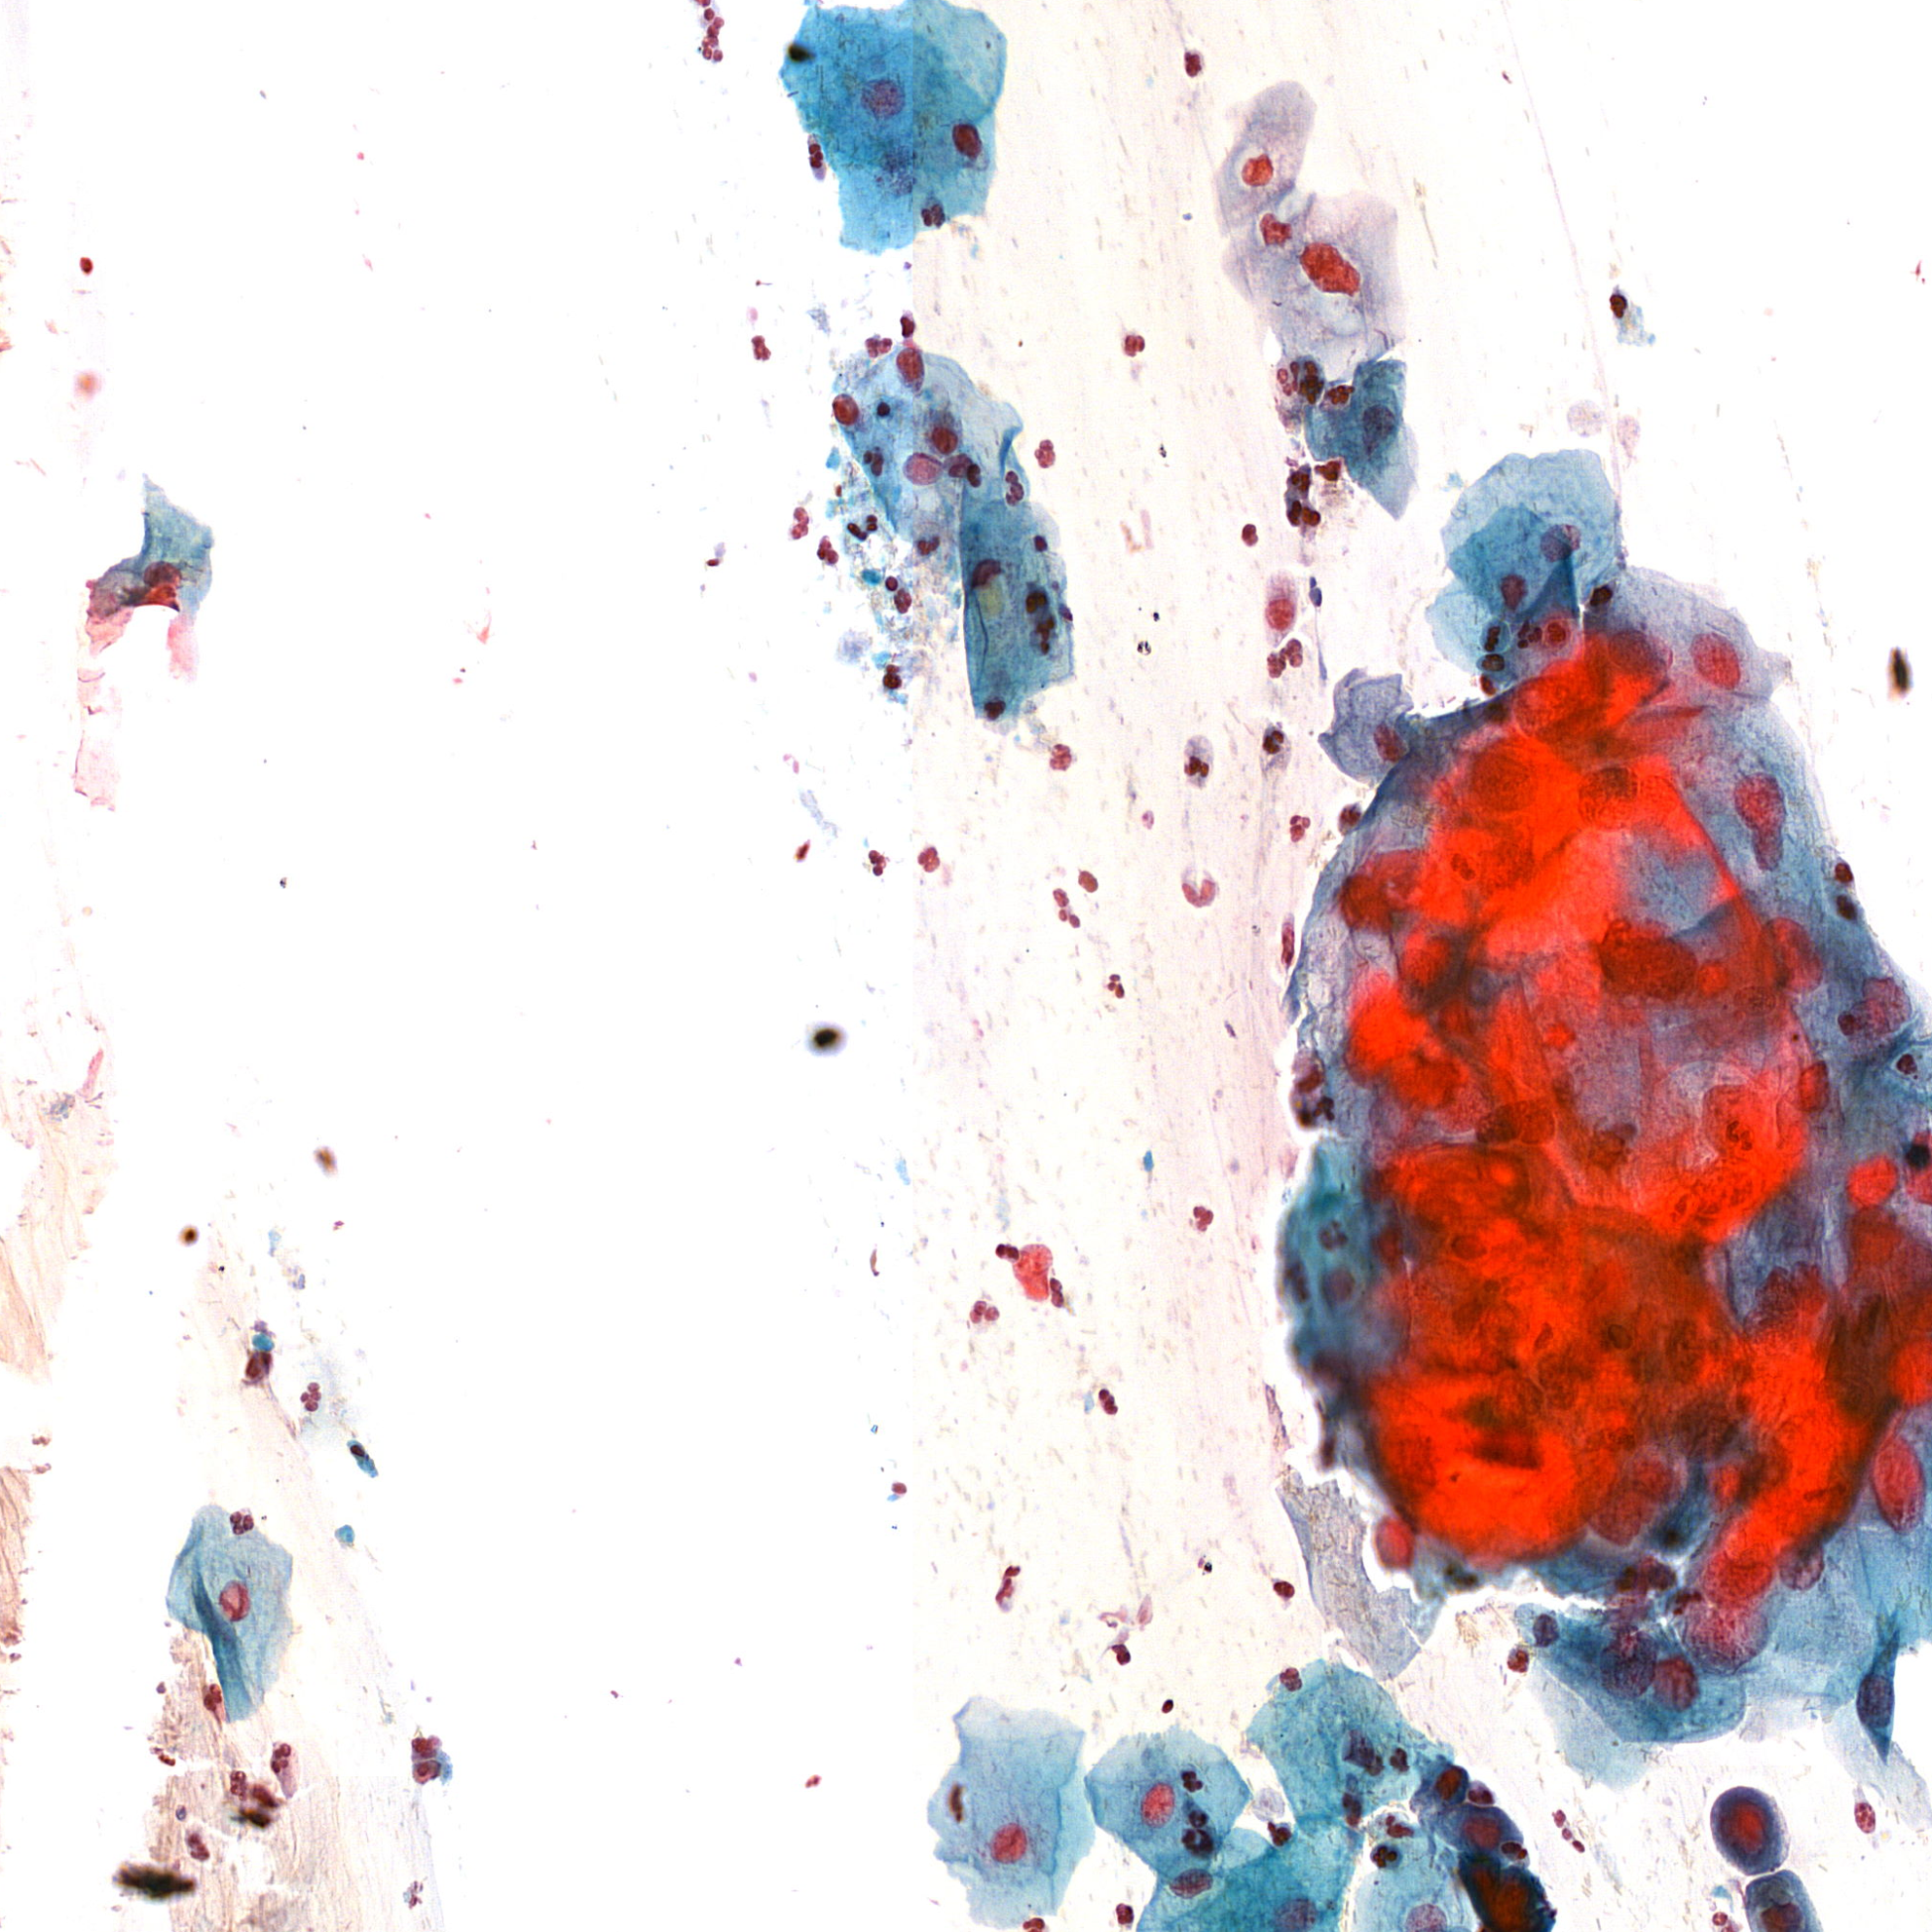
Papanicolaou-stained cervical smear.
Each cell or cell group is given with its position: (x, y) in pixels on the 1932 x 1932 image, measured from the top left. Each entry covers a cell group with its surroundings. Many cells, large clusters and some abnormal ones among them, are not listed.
No epithelial abnormality (NILM) at (891, 170)